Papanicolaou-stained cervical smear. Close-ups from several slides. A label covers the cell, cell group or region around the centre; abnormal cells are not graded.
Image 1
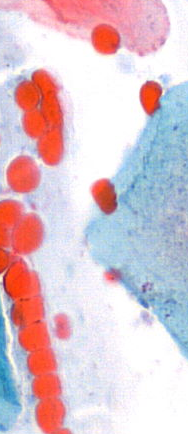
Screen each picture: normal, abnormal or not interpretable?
Seen here: not suitable for evaluation.
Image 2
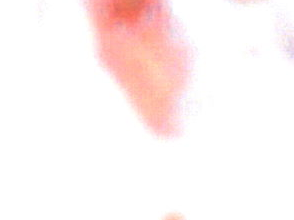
Classified as not suitable for evaluation.
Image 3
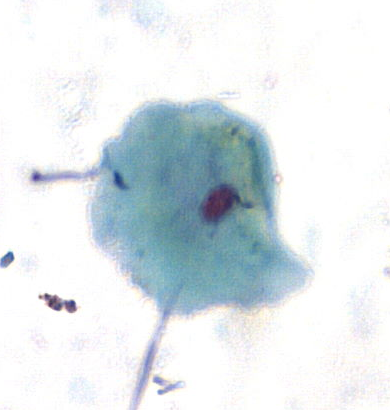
Interpretation: not suitable for evaluation.
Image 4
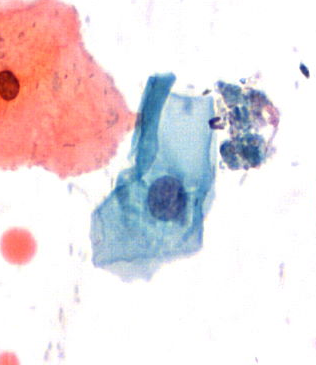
Interpretation: normal cells (NILM).
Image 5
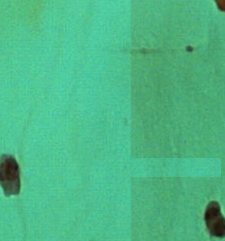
Interpretation: not suitable for evaluation.
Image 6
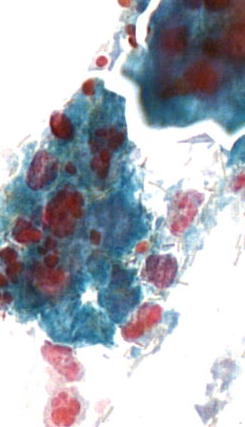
Read as abnormal epithelial cells.